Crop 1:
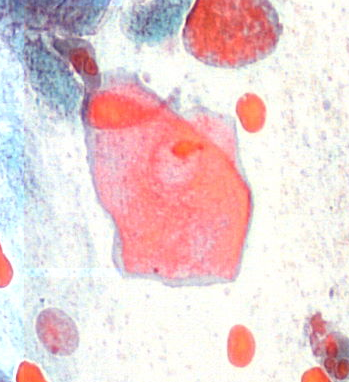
Papanicolaou-stained cervical smear.
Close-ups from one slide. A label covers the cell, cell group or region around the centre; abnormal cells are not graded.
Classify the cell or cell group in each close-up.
Seen here: not suitable for evaluation.
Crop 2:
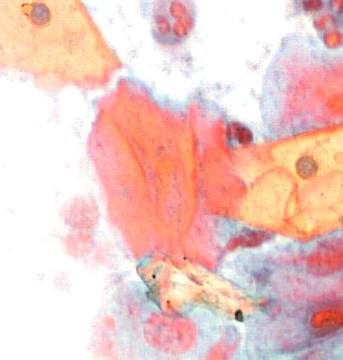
Interpretation: no epithelial abnormality (NILM).
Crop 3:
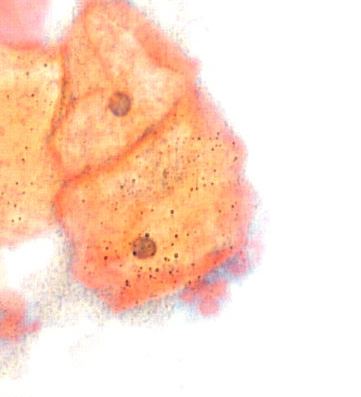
Seen here: no epithelial abnormality (NILM).
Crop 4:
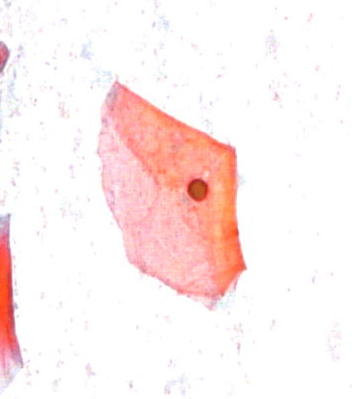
No epithelial abnormality (NILM).